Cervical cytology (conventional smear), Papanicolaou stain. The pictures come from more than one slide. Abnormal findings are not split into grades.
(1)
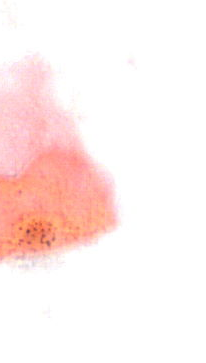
Not suitable for evaluation.
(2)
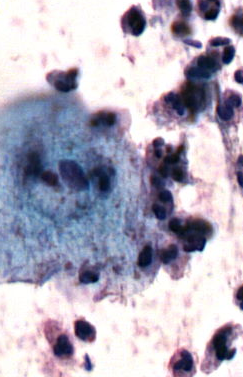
Seen here: no epithelial abnormality (NILM).
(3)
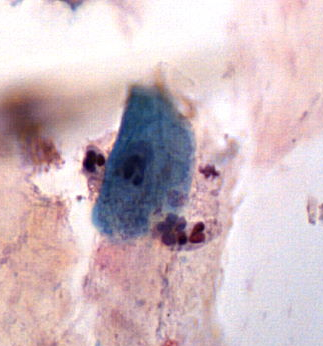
Read as no epithelial abnormality (NILM).
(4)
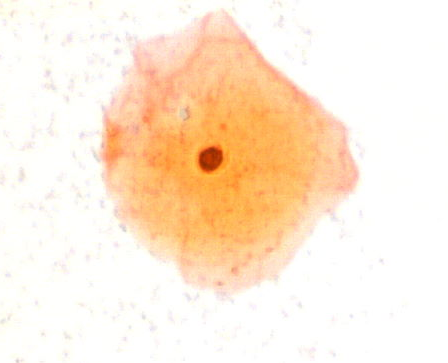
No epithelial abnormality (NILM).
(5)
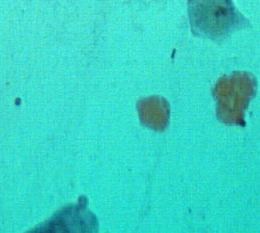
Interpretation: not suitable for evaluation.